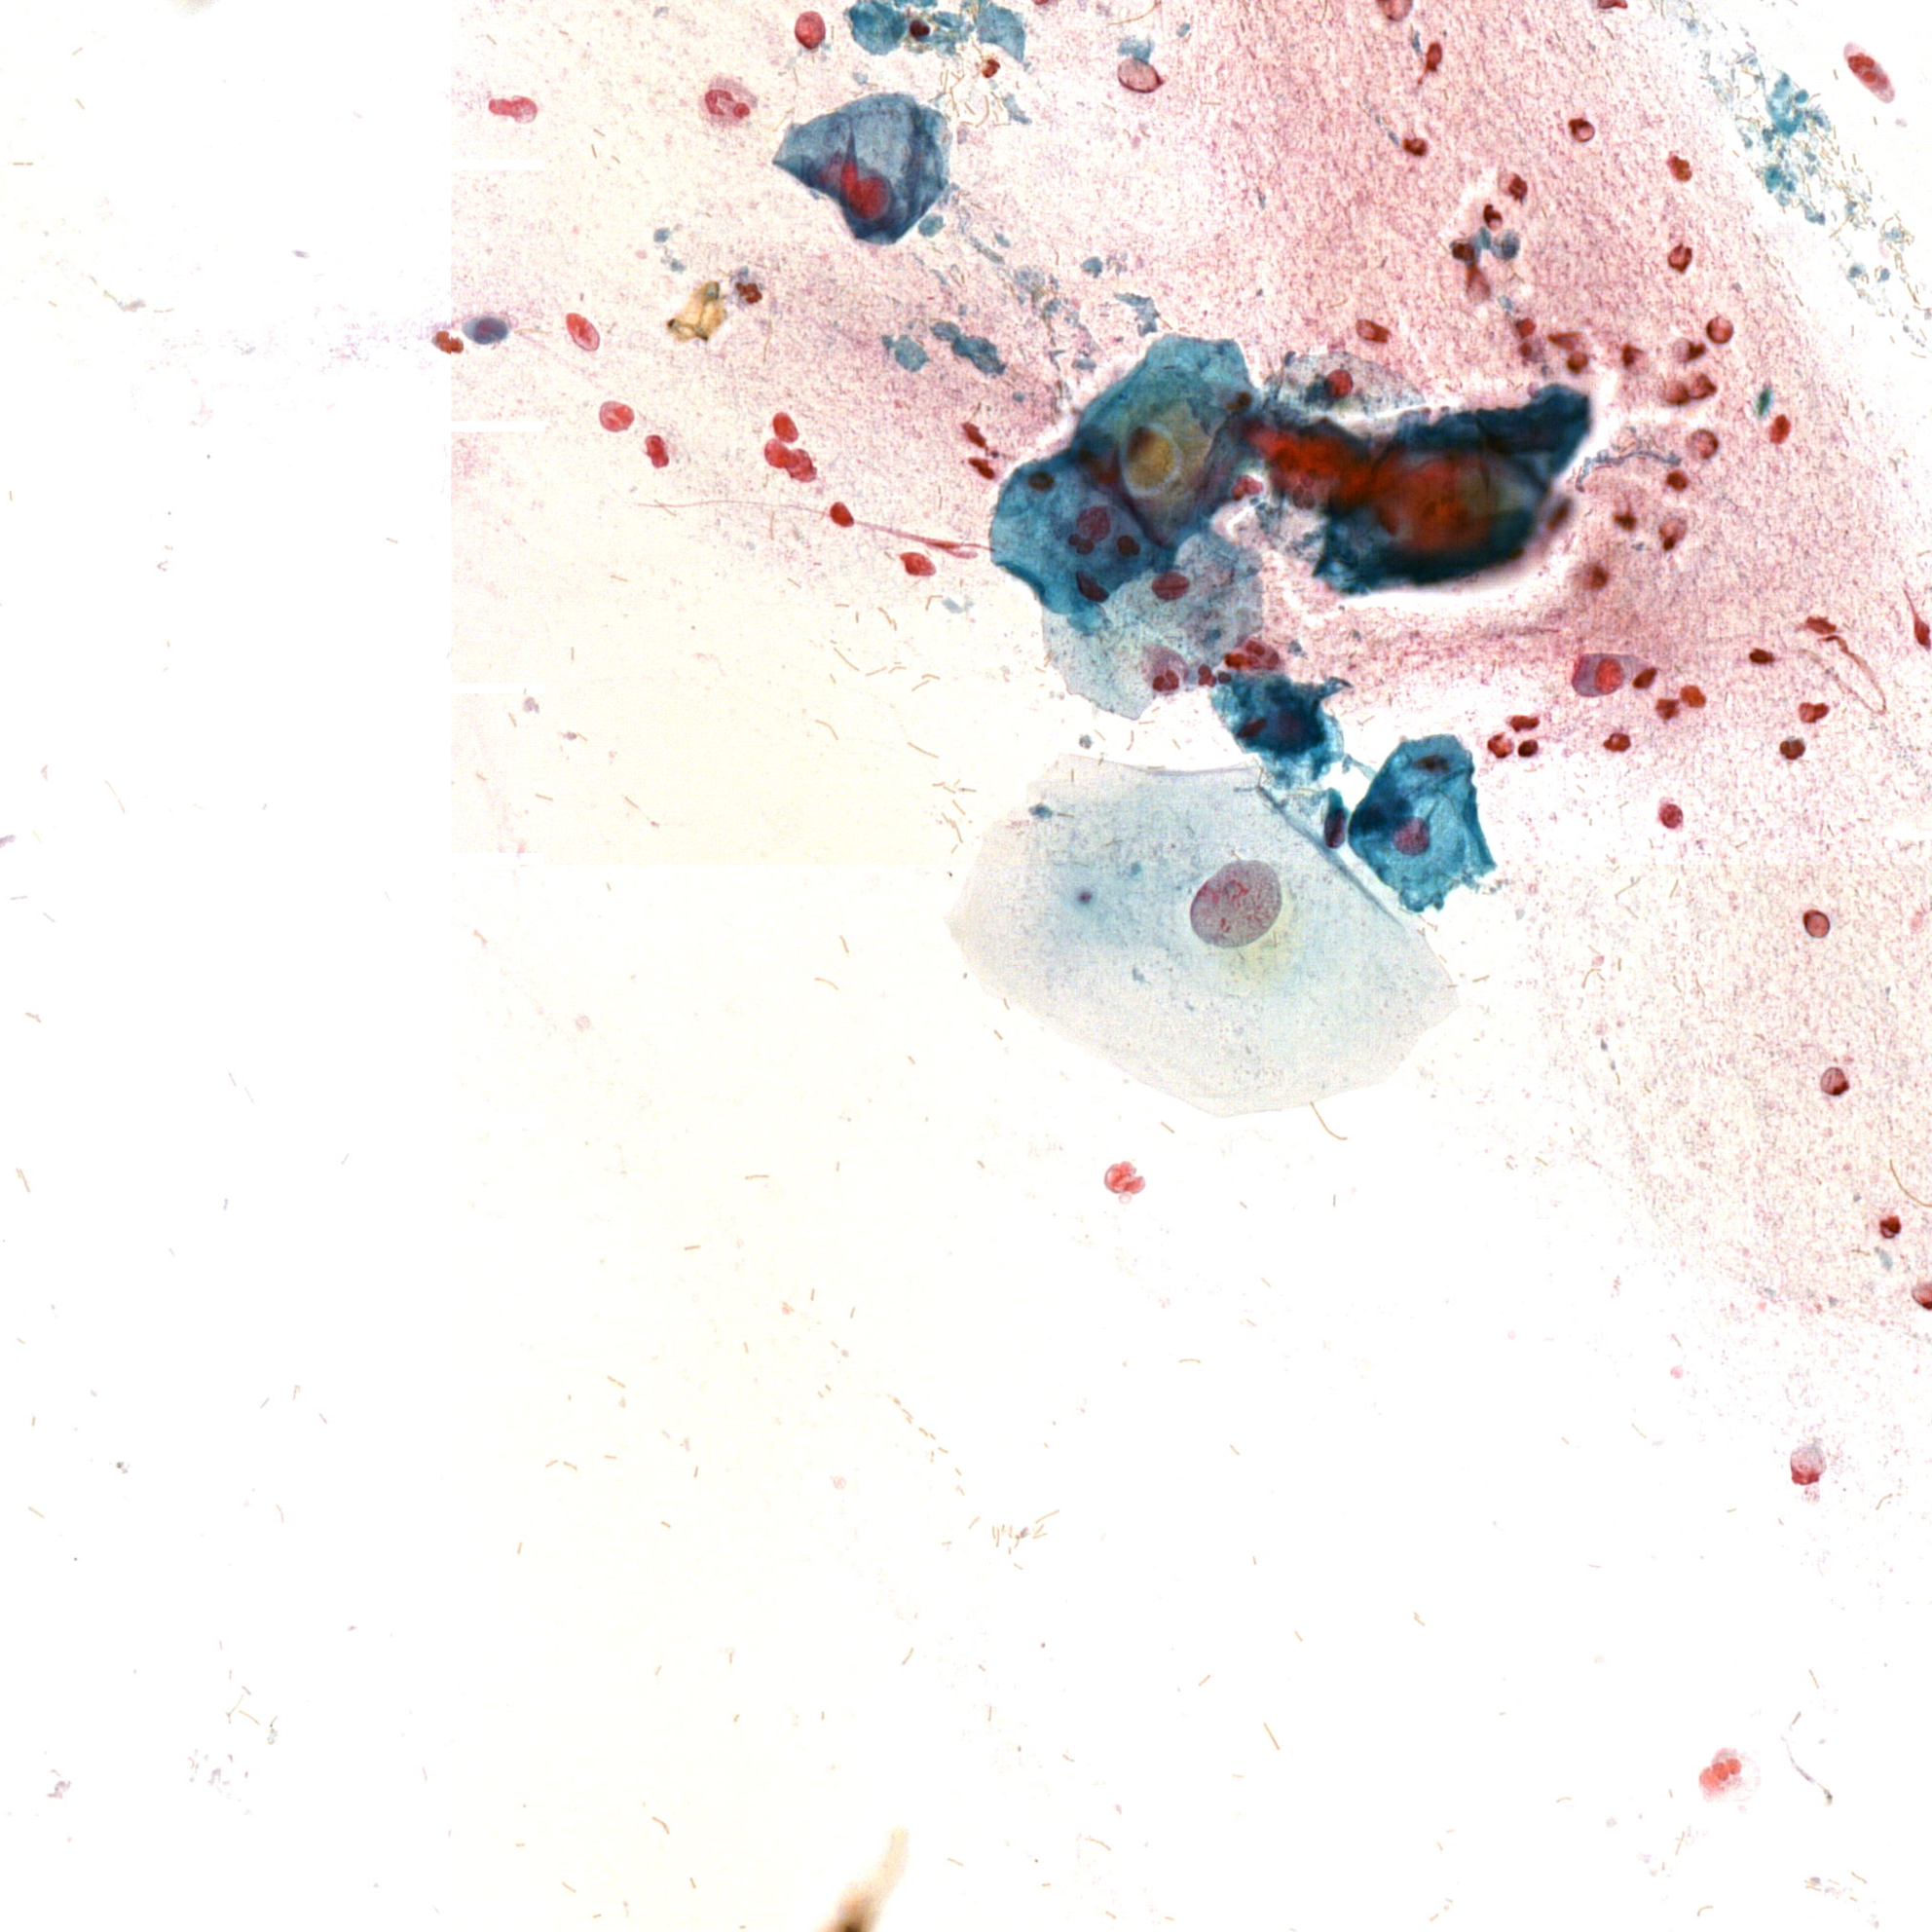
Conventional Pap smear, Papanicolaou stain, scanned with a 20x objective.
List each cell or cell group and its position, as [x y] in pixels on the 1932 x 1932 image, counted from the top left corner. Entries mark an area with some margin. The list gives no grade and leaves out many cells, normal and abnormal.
- [865 167]: negative for intraepithelial lesion or malignancy (NILM)
- [1129 522]: negative for intraepithelial lesion or malignancy (NILM)